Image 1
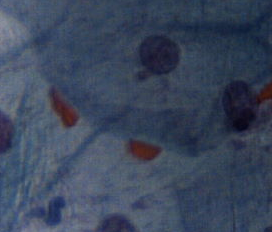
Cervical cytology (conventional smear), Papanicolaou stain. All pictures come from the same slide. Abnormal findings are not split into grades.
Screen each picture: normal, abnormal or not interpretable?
Normal cells (NILM).
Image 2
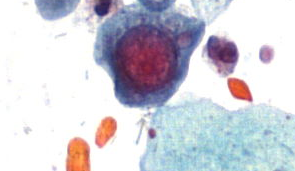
Classified as abnormal cells (epithelial cell abnormality).
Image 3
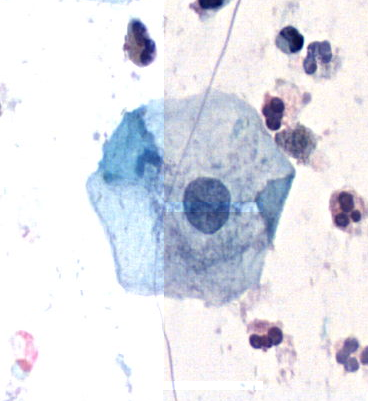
Classified as normal cells (NILM).